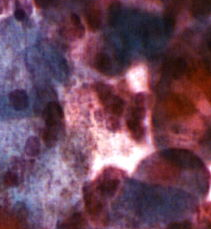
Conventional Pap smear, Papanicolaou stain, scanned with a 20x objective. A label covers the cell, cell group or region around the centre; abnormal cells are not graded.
Screening result: not interpretable